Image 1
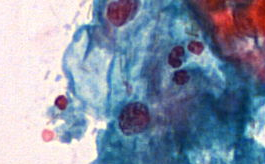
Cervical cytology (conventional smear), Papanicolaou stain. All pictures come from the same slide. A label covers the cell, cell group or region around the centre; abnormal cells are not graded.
Seen here: abnormal cells (epithelial cell abnormality).
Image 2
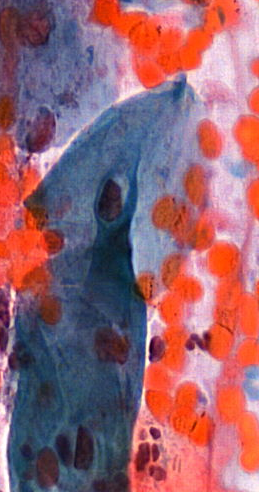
Classified as abnormal cells (epithelial cell abnormality).
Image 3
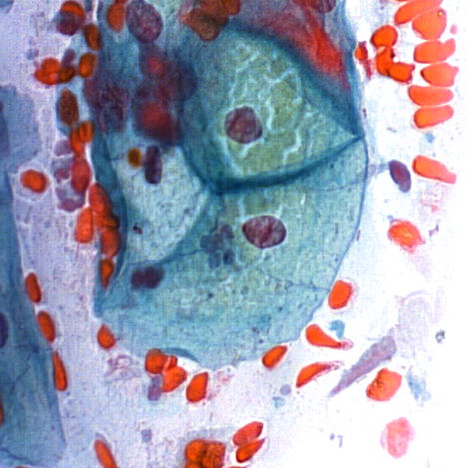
Read as normal, NILM.
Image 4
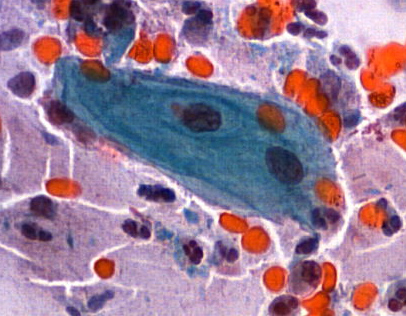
Seen here: abnormal cells (epithelial cell abnormality).
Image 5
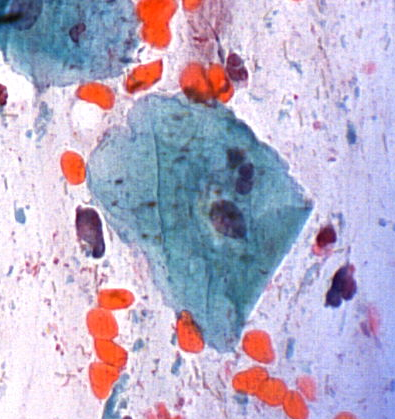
Interpretation: abnormal cells (epithelial cell abnormality).